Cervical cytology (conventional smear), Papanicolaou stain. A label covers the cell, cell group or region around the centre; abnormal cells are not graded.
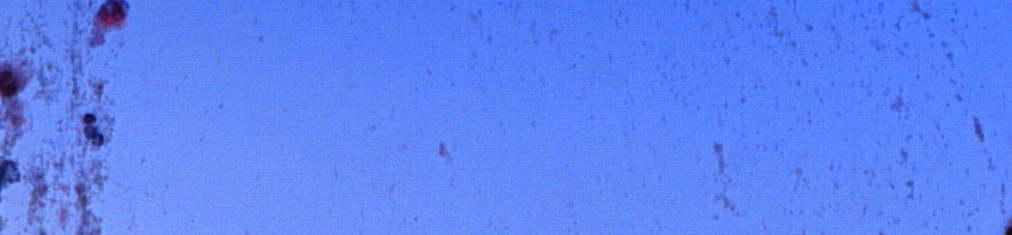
Seen here: not interpretable.